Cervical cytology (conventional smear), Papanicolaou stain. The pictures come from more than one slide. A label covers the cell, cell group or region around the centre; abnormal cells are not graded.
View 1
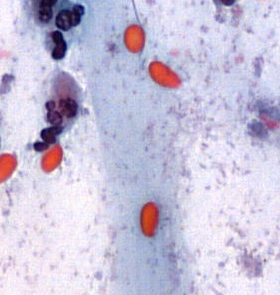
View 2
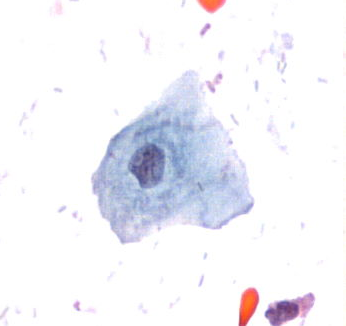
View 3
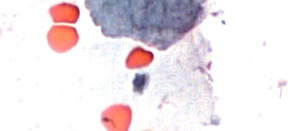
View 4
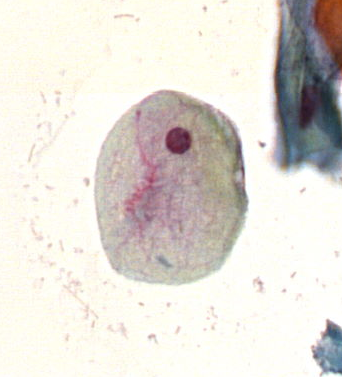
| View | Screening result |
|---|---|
| 1 | not suitable for evaluation |
| 2 | abnormal cells (epithelial cell abnormality) |
| 3 | not suitable for evaluation |
| 4 | negative for intraepithelial lesion or malignancy (NILM) |